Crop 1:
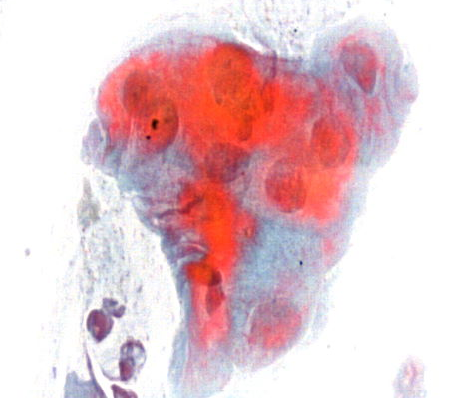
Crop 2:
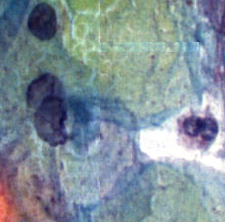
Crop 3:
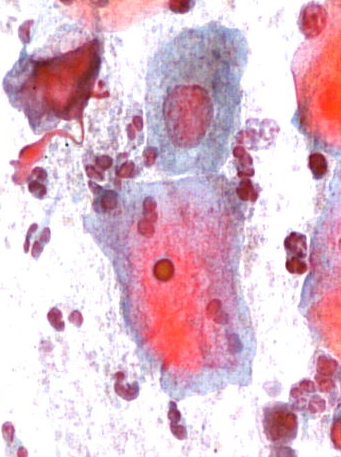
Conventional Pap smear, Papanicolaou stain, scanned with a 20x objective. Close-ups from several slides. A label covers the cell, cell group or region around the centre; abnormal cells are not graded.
Crop 1: epithelial cell abnormality
Crop 2: epithelial cell abnormality
Crop 3: epithelial cell abnormality